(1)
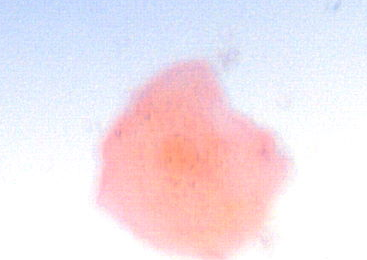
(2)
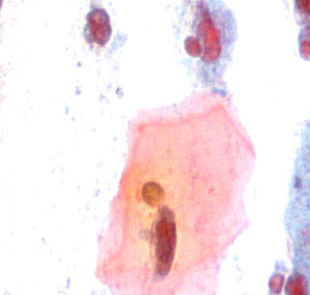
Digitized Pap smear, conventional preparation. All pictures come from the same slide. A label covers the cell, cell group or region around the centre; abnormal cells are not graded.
Image 1: not suitable for evaluation
Image 2: negative for intraepithelial lesion or malignancy (NILM)